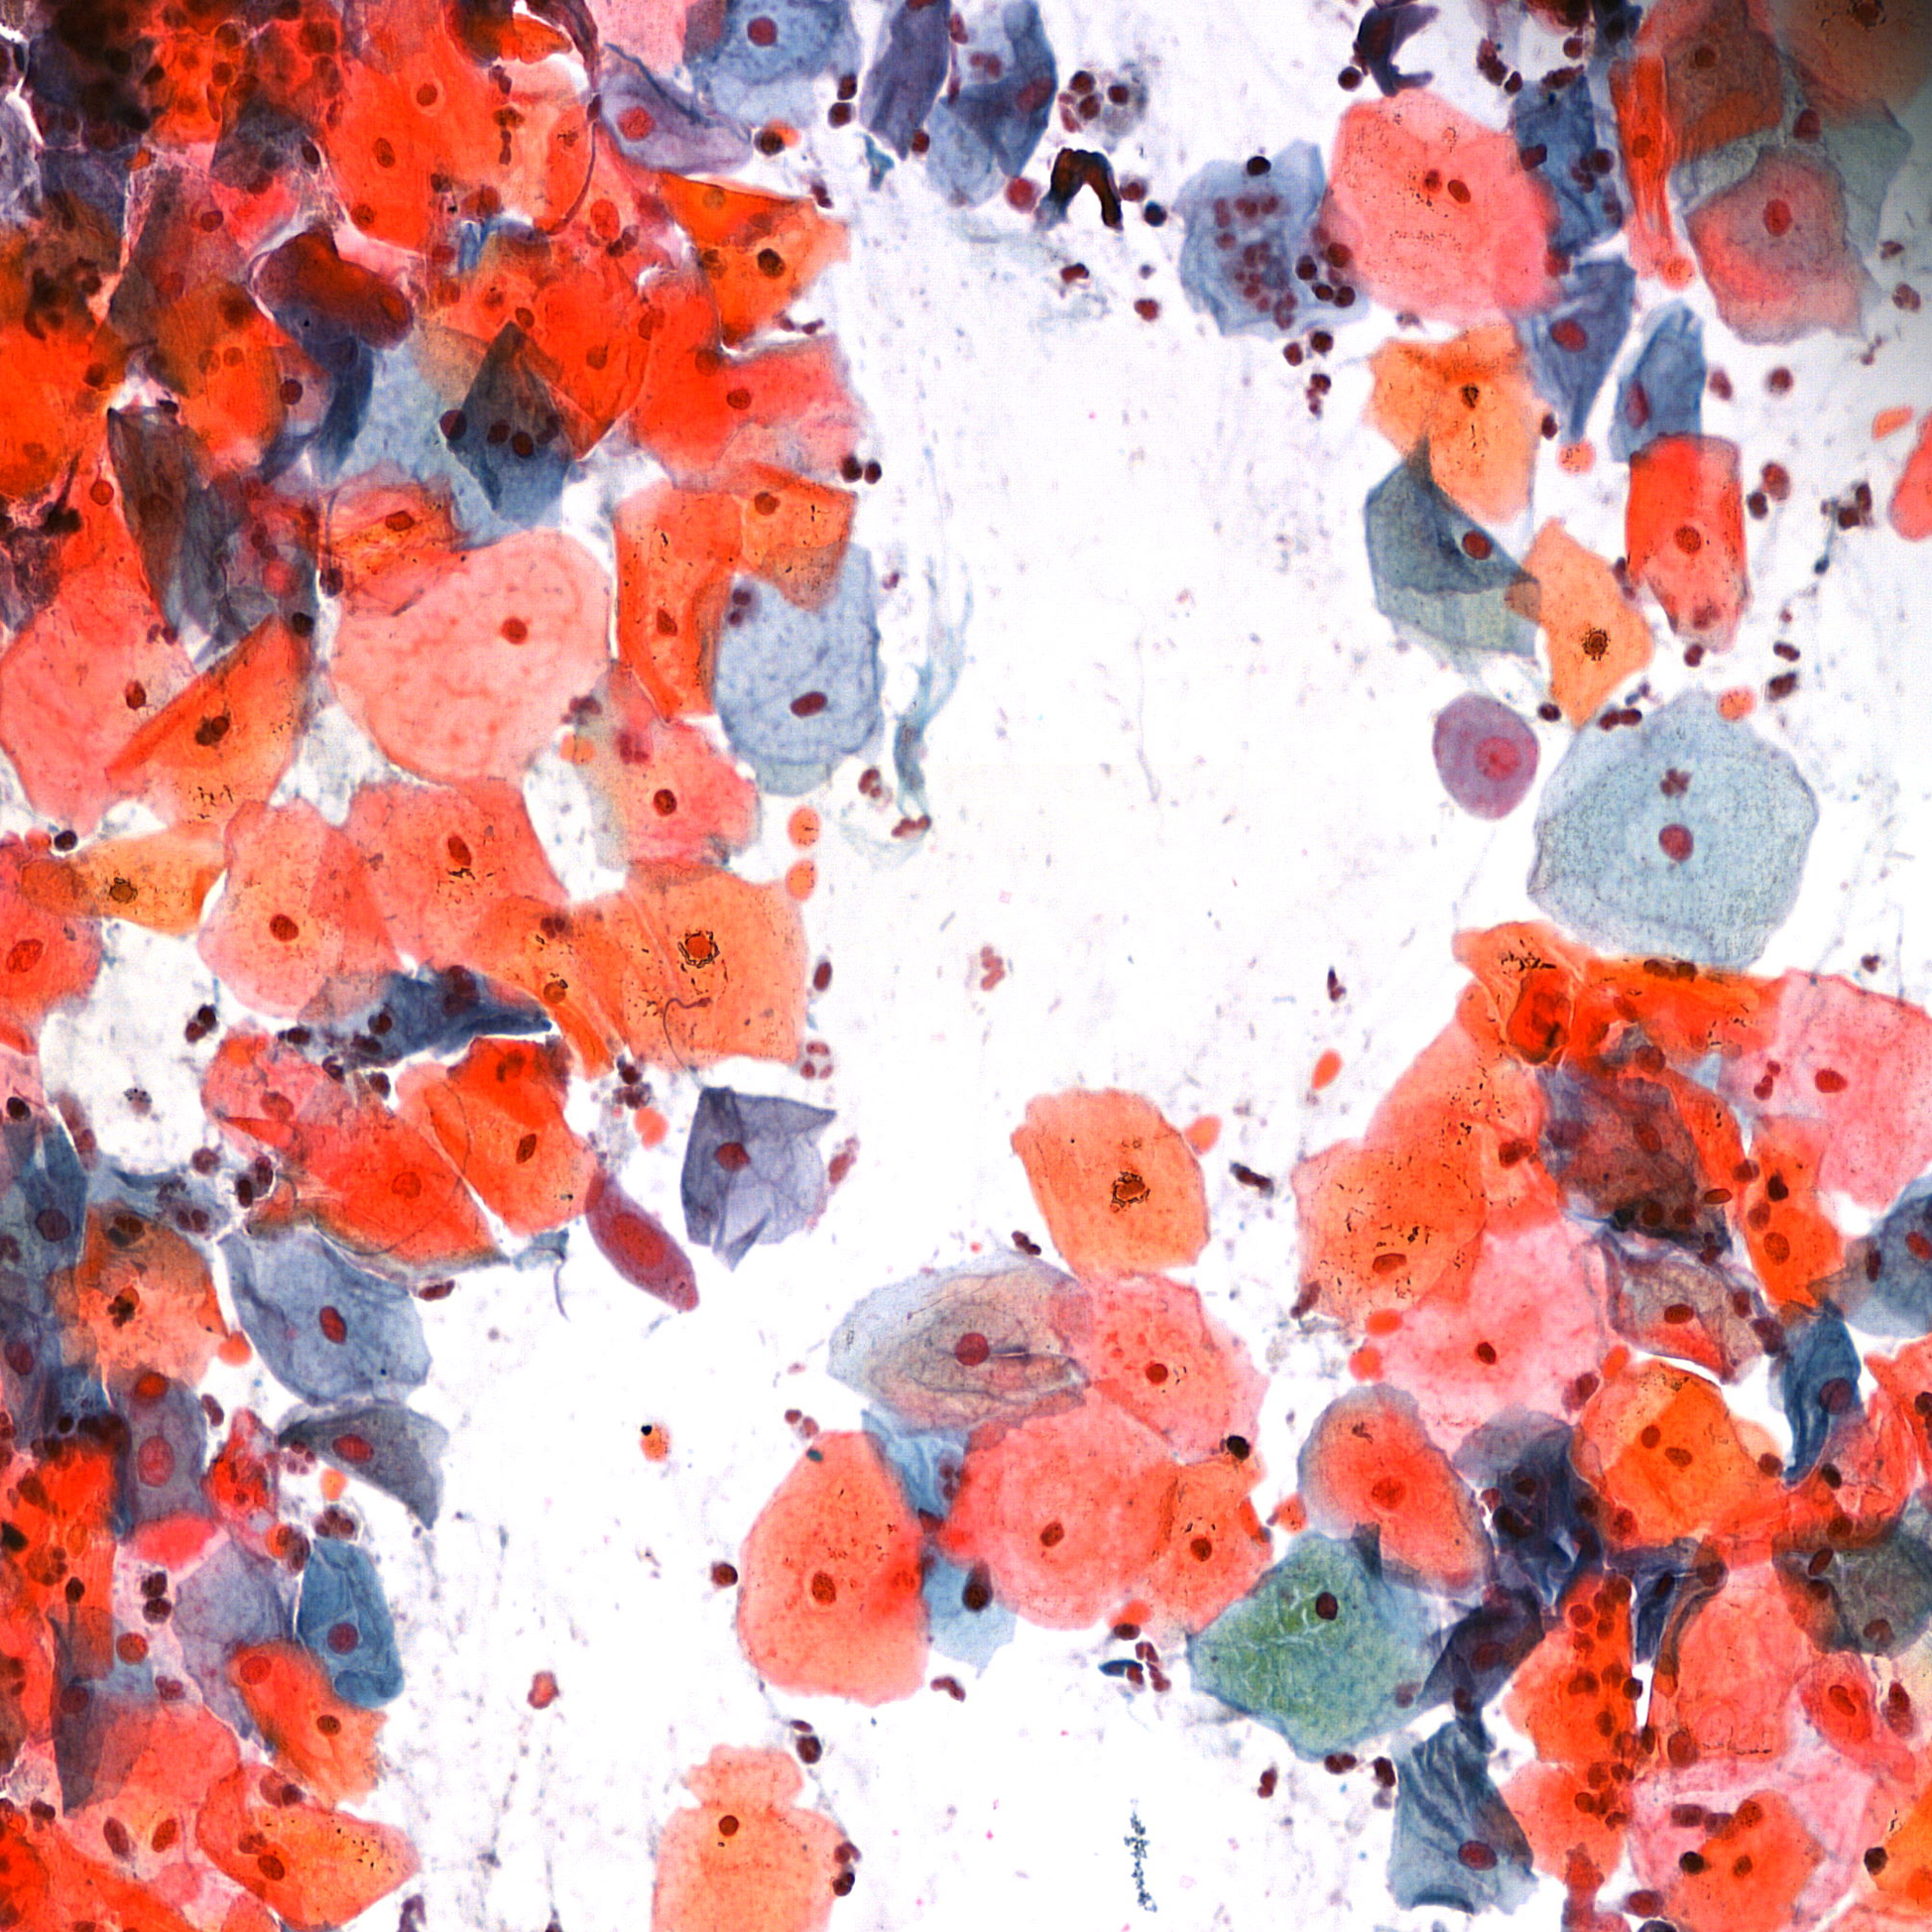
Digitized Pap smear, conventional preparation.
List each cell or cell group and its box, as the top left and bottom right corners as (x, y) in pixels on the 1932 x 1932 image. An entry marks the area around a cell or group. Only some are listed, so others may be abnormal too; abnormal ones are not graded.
1. Normal, NILM: (790, 0), (1144, 285)
2. Normal, NILM: (27, 321), (402, 735)
3. Normal, NILM: (613, 456), (979, 882)